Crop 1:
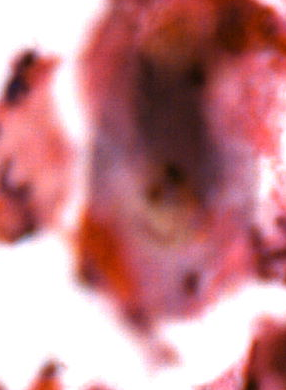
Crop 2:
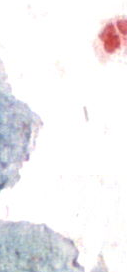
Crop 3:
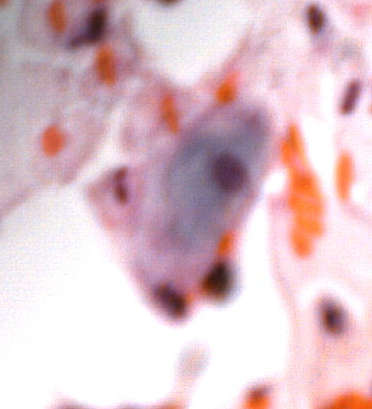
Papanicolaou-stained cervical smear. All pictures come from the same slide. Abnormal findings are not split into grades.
Crop 1: not interpretable
Crop 2: not interpretable
Crop 3: not interpretable